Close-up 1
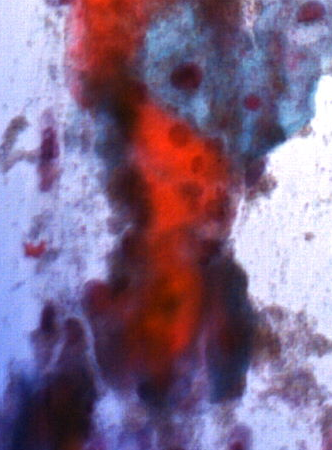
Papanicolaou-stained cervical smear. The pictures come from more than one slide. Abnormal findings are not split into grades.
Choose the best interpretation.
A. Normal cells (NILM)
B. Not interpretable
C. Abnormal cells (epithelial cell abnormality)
B. Not interpretable
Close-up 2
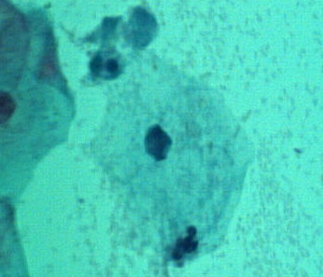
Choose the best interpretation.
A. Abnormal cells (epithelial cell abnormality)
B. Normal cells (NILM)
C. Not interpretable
B. Normal cells (NILM)